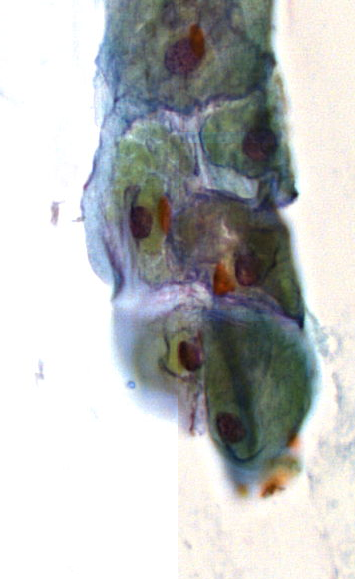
Digitized Pap smear, conventional preparation.
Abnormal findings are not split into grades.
Screening result: normal, NILM